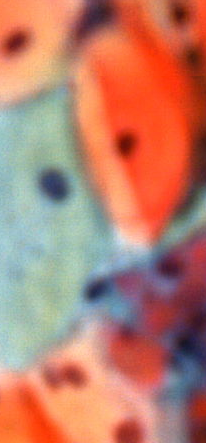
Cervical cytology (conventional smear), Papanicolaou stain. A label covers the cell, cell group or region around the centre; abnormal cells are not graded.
Read as unsuitable for assessment.